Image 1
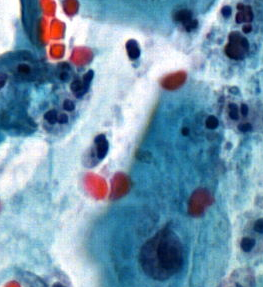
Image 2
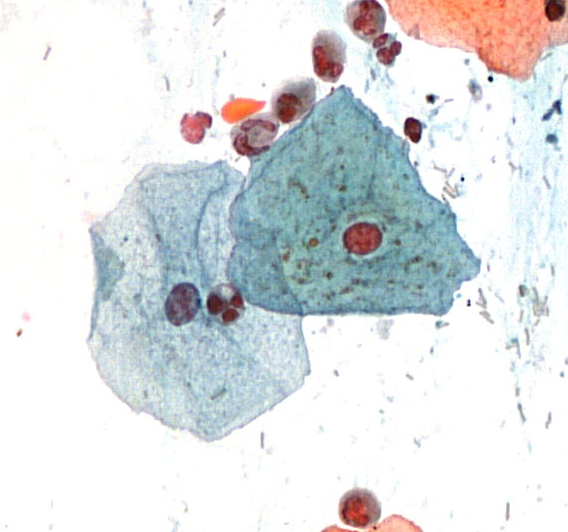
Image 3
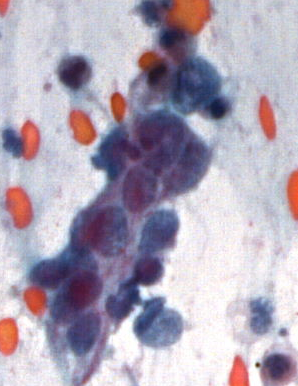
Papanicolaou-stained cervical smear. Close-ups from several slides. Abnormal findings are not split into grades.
Image 1: abnormal cells (epithelial cell abnormality)
Image 2: negative for intraepithelial lesion or malignancy (NILM)
Image 3: abnormal cells (epithelial cell abnormality)